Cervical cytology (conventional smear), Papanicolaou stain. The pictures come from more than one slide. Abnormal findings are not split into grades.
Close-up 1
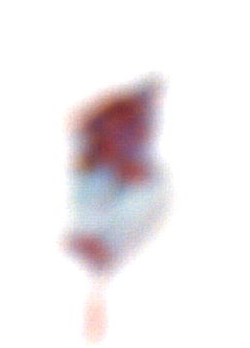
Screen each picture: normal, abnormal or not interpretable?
Seen here: not suitable for evaluation.
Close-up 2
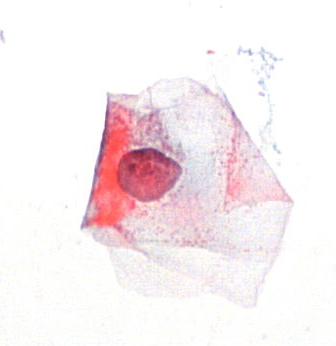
Read as abnormal epithelial cells.
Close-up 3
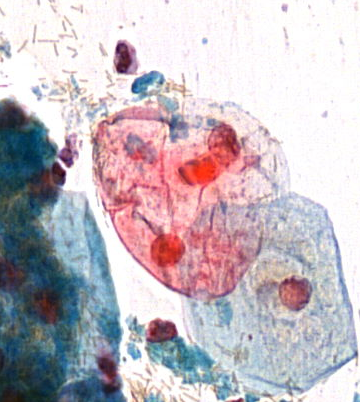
Read as normal, NILM.
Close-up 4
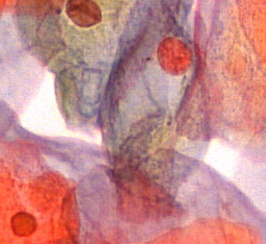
Read as normal, NILM.
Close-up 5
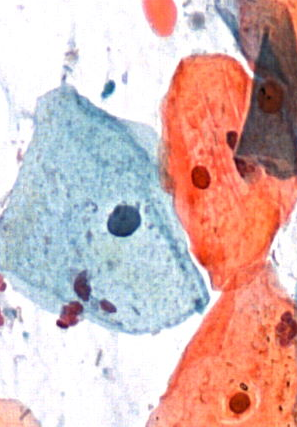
Interpretation: normal, NILM.
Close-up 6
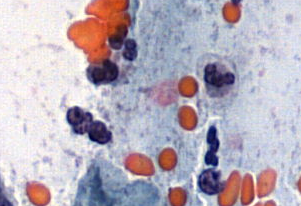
Read as not suitable for evaluation.